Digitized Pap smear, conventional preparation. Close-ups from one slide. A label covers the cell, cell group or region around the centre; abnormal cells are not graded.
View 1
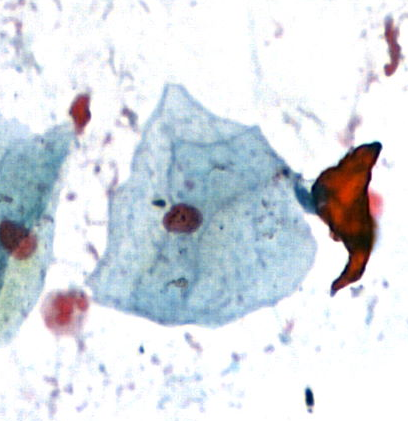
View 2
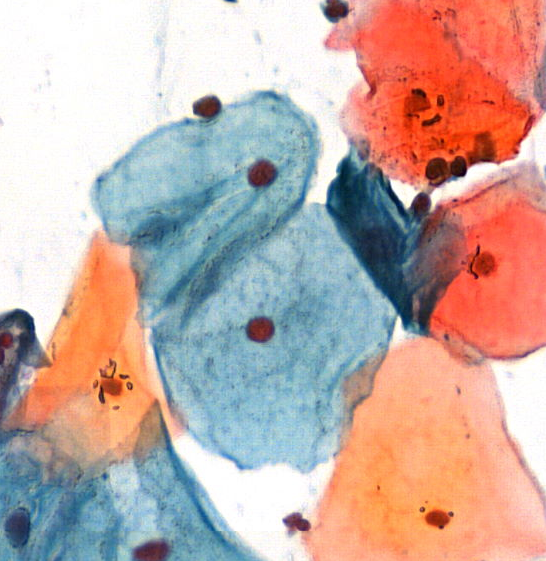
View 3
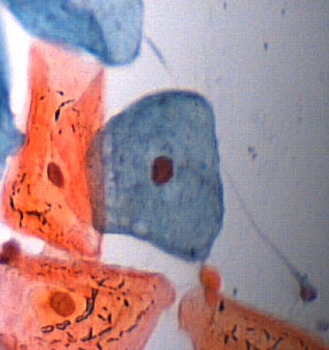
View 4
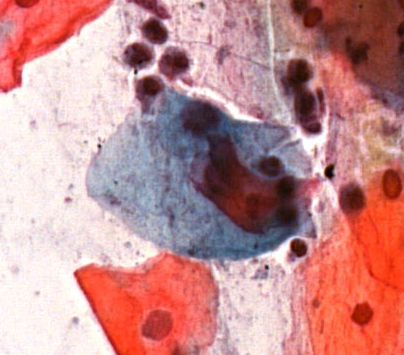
View 1: normal cells (NILM)
View 2: normal cells (NILM)
View 3: normal cells (NILM)
View 4: not suitable for evaluation